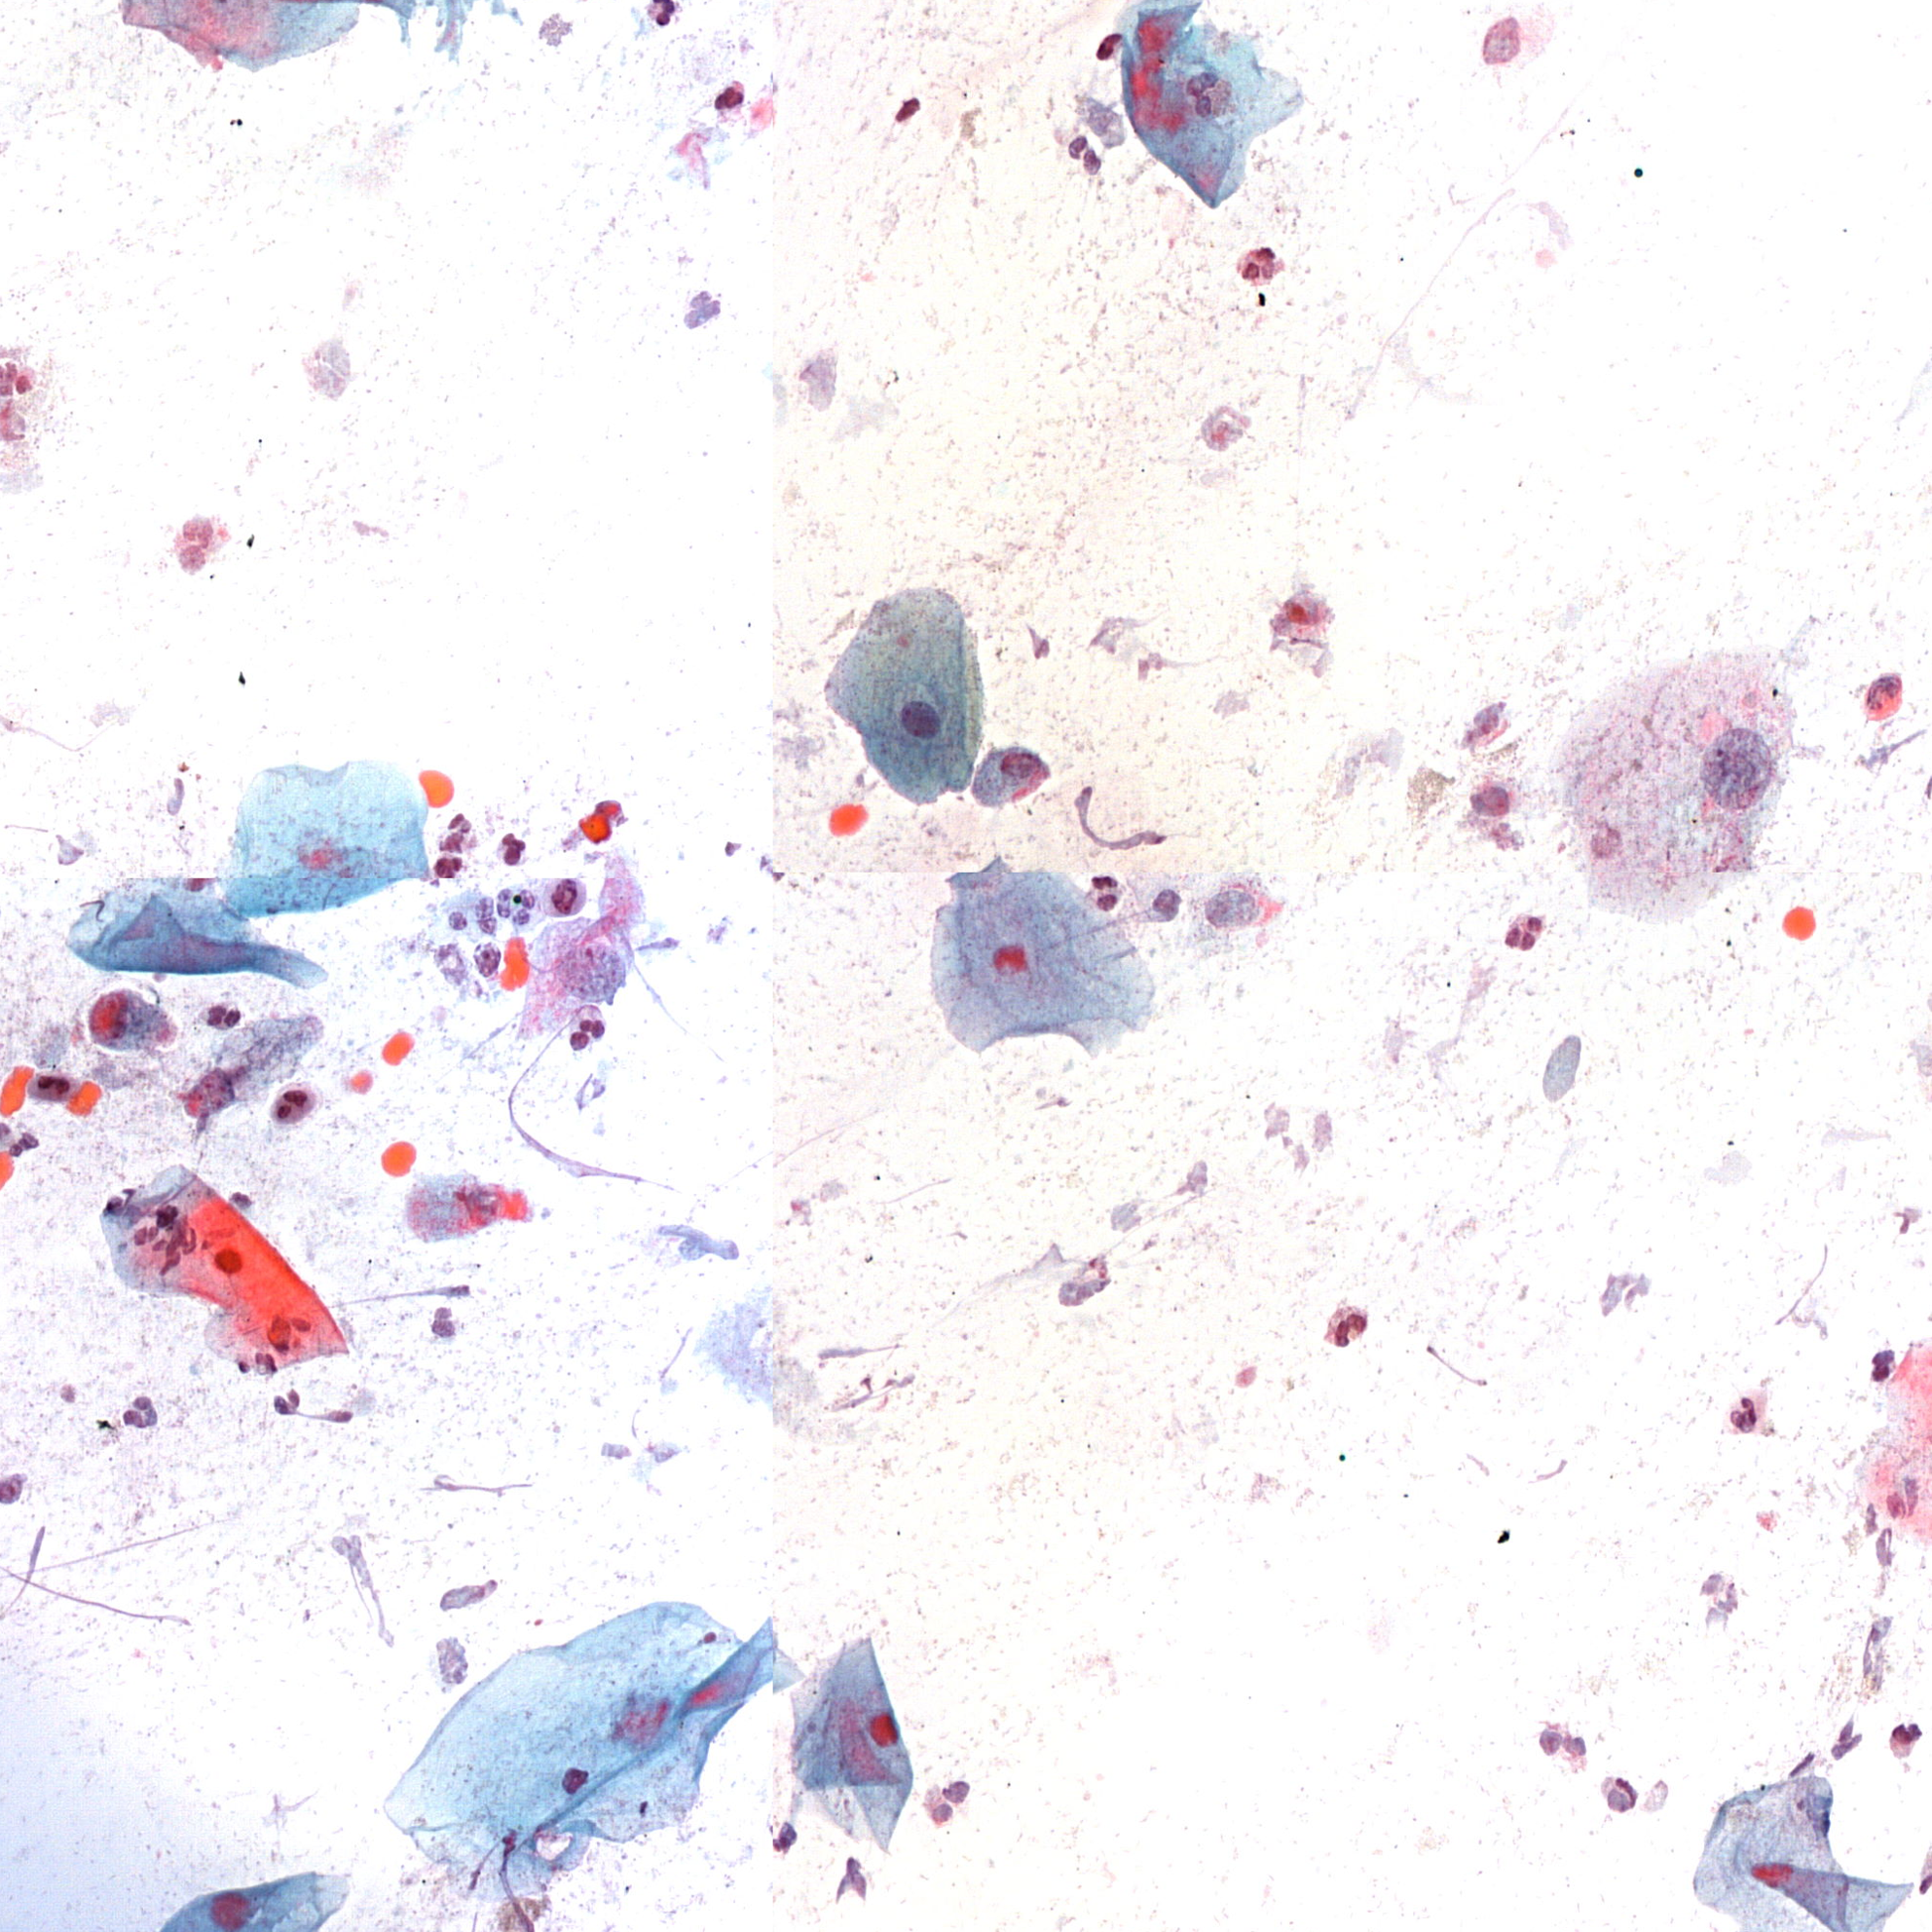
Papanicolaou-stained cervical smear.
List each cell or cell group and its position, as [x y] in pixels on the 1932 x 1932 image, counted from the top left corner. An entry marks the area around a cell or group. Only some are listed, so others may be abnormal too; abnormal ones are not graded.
1. Normal, NILM: [1205 94]
2. Normal, NILM: [909 695]
3. Epithelial cell abnormality: [1704 711]
4. Normal, NILM: [220 1280]
5. Normal, NILM: [601 1724]